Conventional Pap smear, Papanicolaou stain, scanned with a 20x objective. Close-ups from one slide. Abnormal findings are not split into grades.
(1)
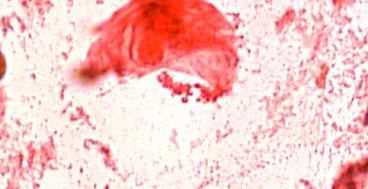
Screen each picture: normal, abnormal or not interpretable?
Not suitable for evaluation.
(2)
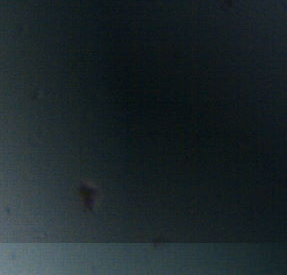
Seen here: not suitable for evaluation.
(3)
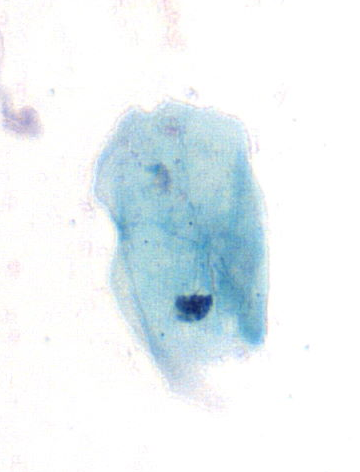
Seen here: not suitable for evaluation.
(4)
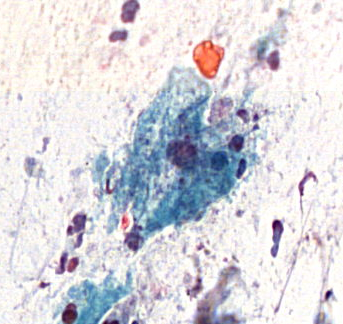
Seen here: not suitable for evaluation.
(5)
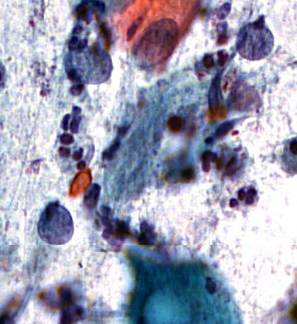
Seen here: not suitable for evaluation.